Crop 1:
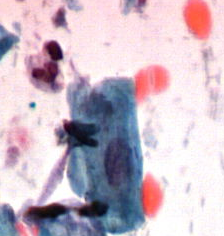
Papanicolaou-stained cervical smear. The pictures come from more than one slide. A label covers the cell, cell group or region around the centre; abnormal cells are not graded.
{"screening_result": "normal cells (NILM)"}
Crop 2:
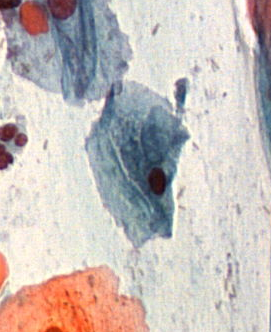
{"screening_result": "normal cells (NILM)"}
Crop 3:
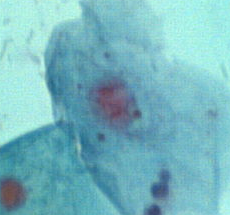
{"screening_result": "normal cells (NILM)"}
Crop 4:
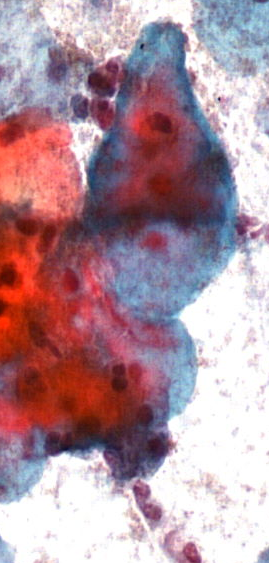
{"screening_result": "normal cells (NILM)"}